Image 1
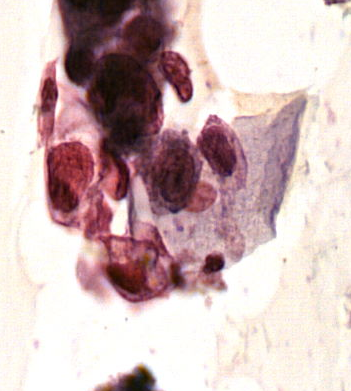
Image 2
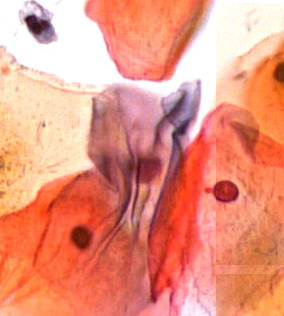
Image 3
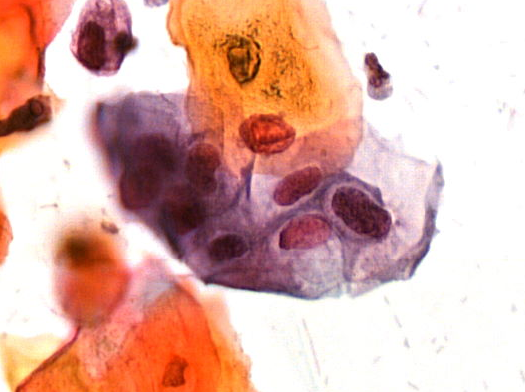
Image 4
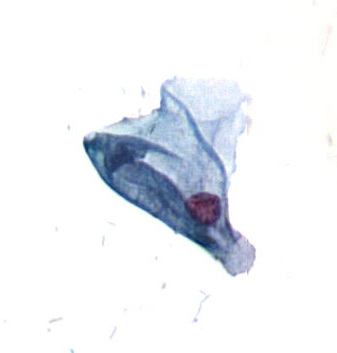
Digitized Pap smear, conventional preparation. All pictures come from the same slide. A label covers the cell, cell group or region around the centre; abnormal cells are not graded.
Image 1: abnormal epithelial cells
Image 2: normal cells (NILM)
Image 3: abnormal epithelial cells
Image 4: normal cells (NILM)